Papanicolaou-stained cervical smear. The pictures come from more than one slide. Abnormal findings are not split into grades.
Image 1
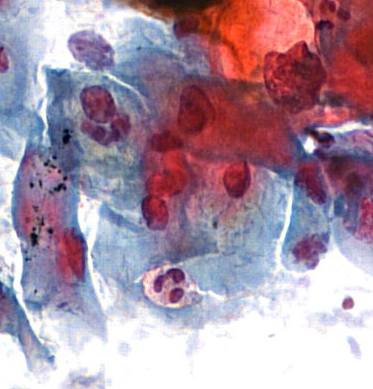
Abnormal cells (epithelial cell abnormality).
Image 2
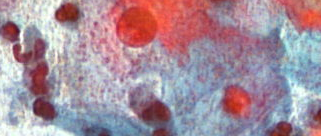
Classified as not interpretable.
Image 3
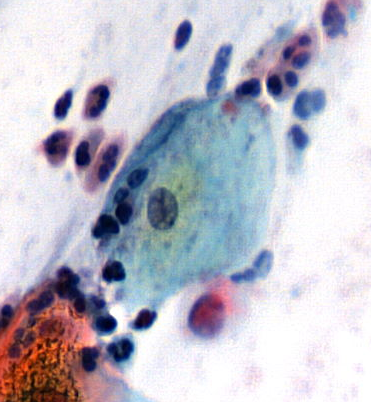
Not interpretable.